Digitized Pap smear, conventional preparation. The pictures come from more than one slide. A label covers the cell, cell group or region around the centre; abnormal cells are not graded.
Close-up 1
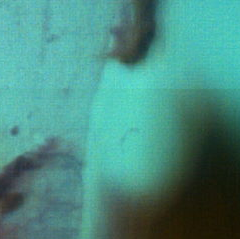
Not interpretable.
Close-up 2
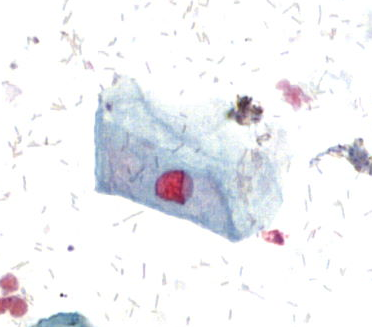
Interpretation: no epithelial abnormality (NILM).